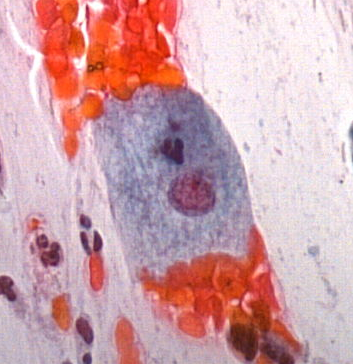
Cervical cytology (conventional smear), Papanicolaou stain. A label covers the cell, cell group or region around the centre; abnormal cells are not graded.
Interpretation: no epithelial abnormality (NILM).